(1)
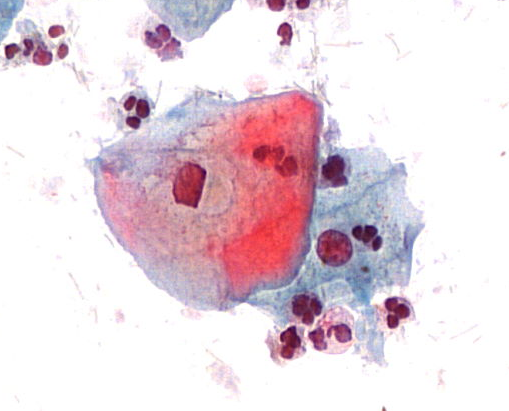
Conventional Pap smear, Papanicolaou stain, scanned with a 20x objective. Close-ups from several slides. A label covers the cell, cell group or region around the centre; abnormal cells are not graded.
Screening result: no epithelial abnormality (NILM)
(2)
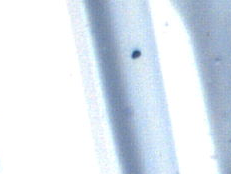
Screening result: unsuitable for assessment
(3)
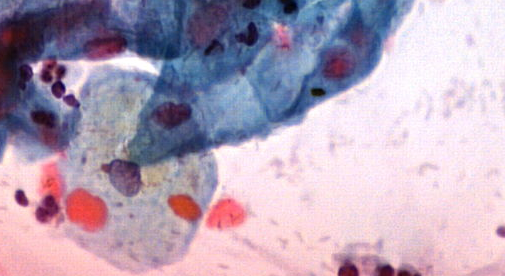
Screening result: no epithelial abnormality (NILM)
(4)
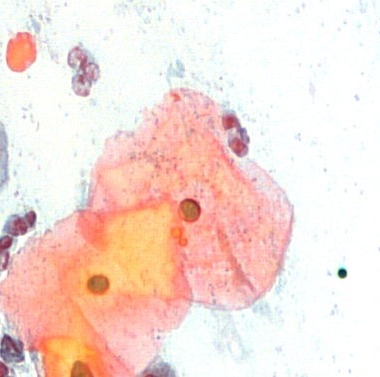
Screening result: no epithelial abnormality (NILM)
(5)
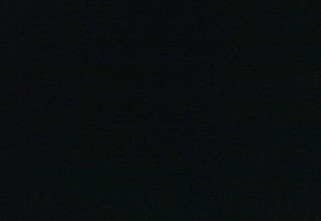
Screening result: unsuitable for assessment
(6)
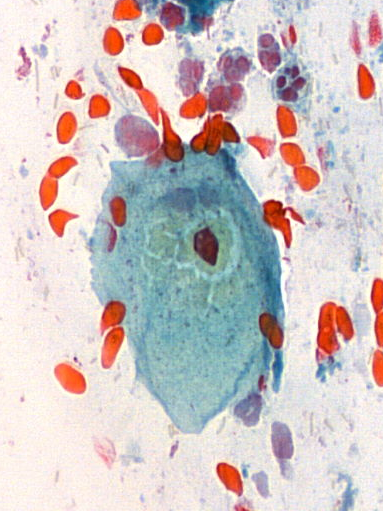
Screening result: no epithelial abnormality (NILM)